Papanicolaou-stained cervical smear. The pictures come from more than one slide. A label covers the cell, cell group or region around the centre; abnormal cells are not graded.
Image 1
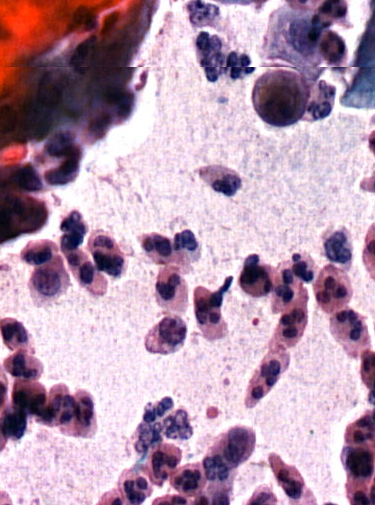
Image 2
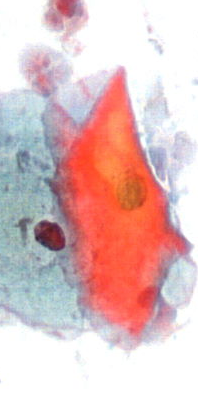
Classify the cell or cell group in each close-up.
Image 1: not interpretable
Image 2: normal, NILM